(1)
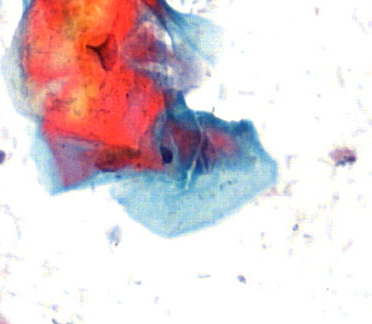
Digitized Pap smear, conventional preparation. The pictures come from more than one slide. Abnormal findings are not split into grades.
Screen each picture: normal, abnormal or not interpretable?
Negative for intraepithelial lesion or malignancy (NILM).
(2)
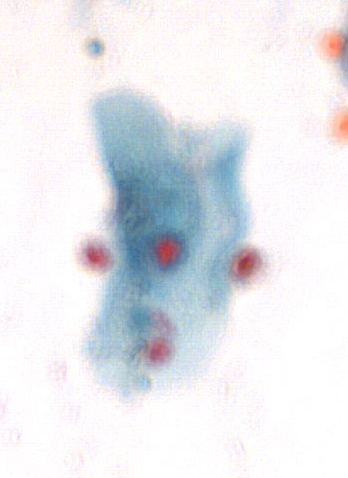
Read as not suitable for evaluation.
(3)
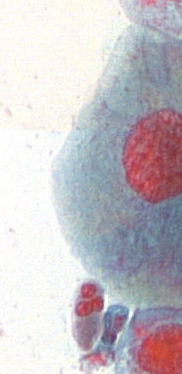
Epithelial cell abnormality.
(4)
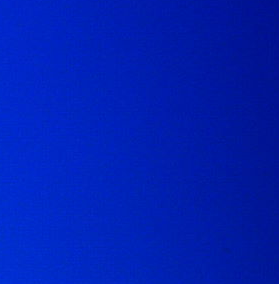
Classified as not suitable for evaluation.